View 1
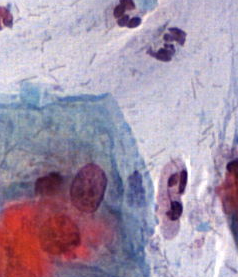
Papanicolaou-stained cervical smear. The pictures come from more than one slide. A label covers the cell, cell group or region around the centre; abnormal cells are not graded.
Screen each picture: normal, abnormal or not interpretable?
Interpretation: normal, NILM.
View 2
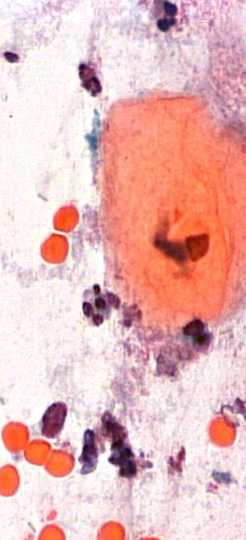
Seen here: normal, NILM.